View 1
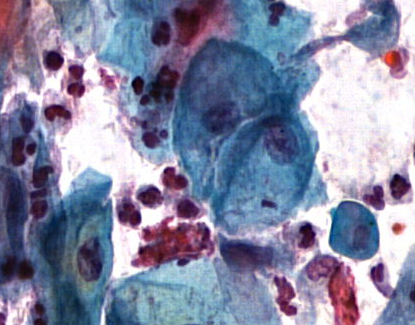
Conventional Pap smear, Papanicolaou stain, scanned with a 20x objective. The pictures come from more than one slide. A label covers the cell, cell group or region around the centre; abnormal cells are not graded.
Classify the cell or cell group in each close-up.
Seen here: abnormal epithelial cells.
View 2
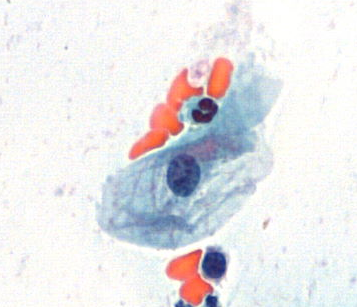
Interpretation: normal cells (NILM).
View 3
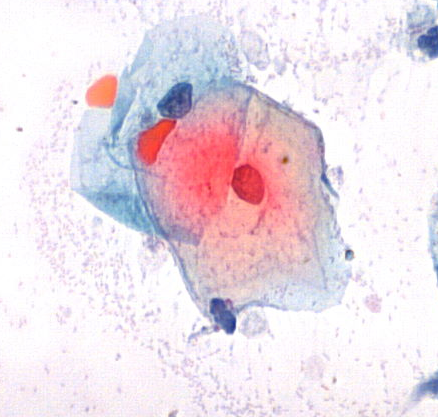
Interpretation: normal cells (NILM).